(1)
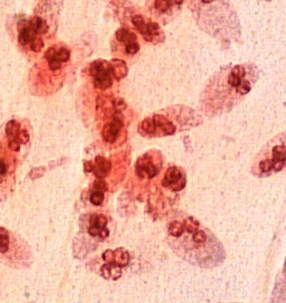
Conventional Pap smear, Papanicolaou stain, scanned with a 20x objective.
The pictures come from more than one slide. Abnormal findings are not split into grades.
Screening result: abnormal cells (epithelial cell abnormality)
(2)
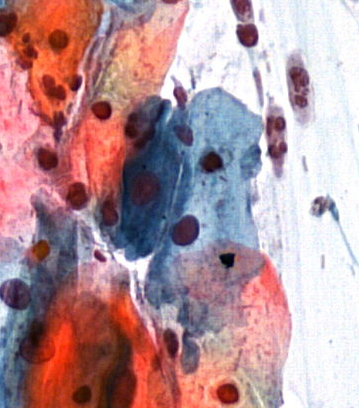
Screening result: negative for intraepithelial lesion or malignancy (NILM)